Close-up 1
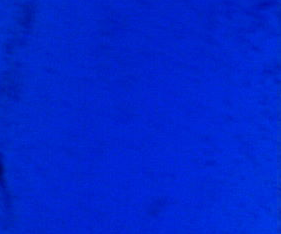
Papanicolaou-stained cervical smear.
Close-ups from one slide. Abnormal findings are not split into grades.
Read as not suitable for evaluation.
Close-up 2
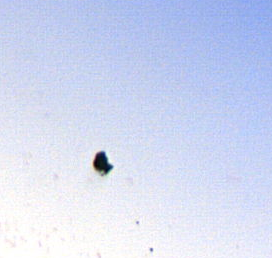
Not suitable for evaluation.
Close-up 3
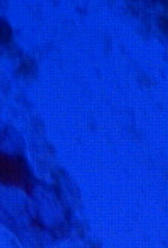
Read as not suitable for evaluation.
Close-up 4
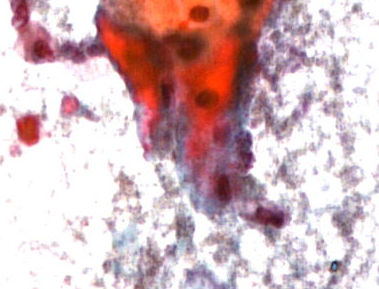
Seen here: not suitable for evaluation.
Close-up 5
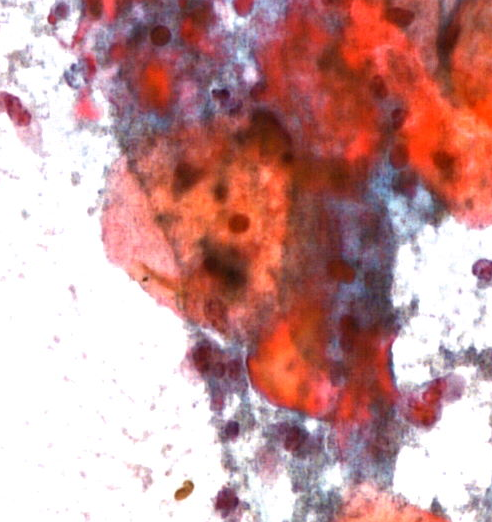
Classified as not suitable for evaluation.